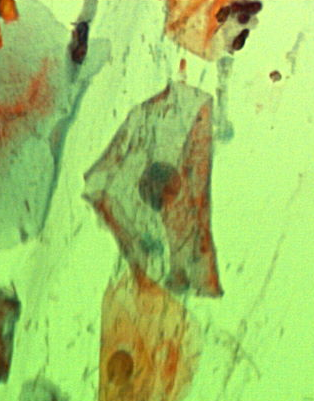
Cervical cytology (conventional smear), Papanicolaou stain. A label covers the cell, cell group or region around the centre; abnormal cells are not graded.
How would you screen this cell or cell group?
Classified as negative for intraepithelial lesion or malignancy (NILM).